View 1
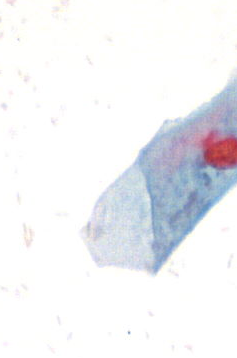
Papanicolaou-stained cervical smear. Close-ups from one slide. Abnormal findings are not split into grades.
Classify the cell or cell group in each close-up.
Seen here: not suitable for evaluation.
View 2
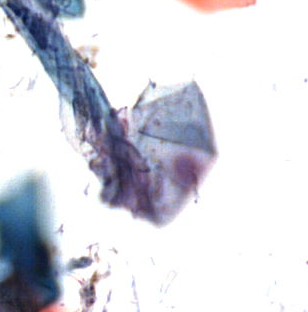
Seen here: not suitable for evaluation.
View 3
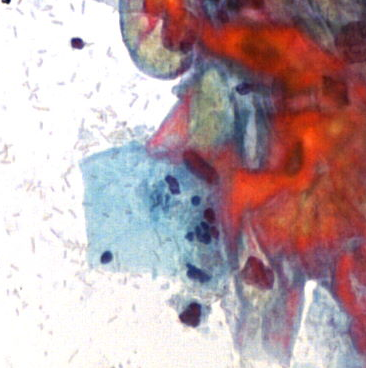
Not suitable for evaluation.
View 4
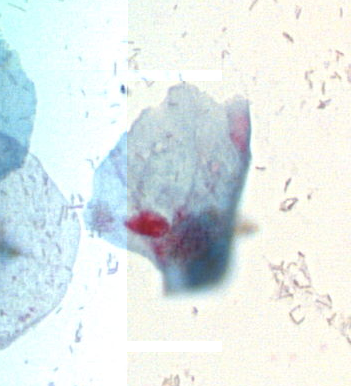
Interpretation: not suitable for evaluation.